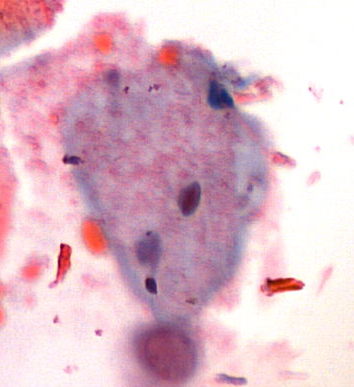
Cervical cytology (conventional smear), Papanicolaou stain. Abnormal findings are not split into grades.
Read as normal cells (NILM).